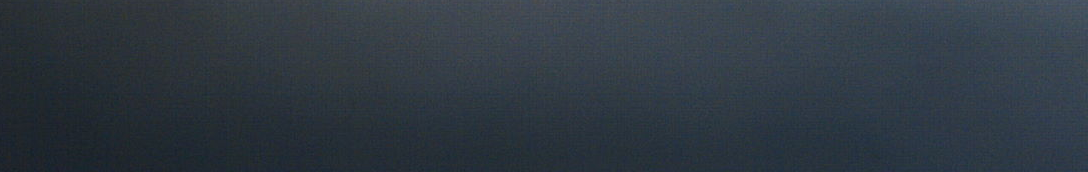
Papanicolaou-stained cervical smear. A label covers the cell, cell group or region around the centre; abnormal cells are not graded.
Not interpretable.